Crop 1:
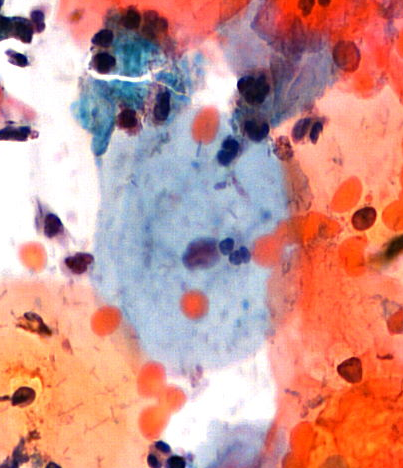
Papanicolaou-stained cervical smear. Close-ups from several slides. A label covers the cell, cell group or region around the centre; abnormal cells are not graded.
{"screening_result": "normal cells (NILM)"}
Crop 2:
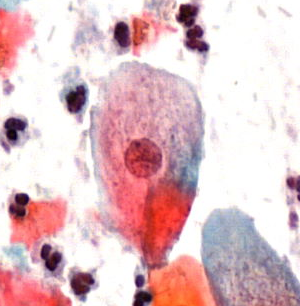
{"screening_result": "normal cells (NILM)"}
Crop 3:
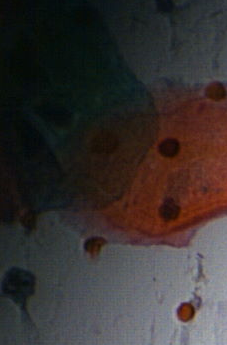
{"screening_result": "normal cells (NILM)"}